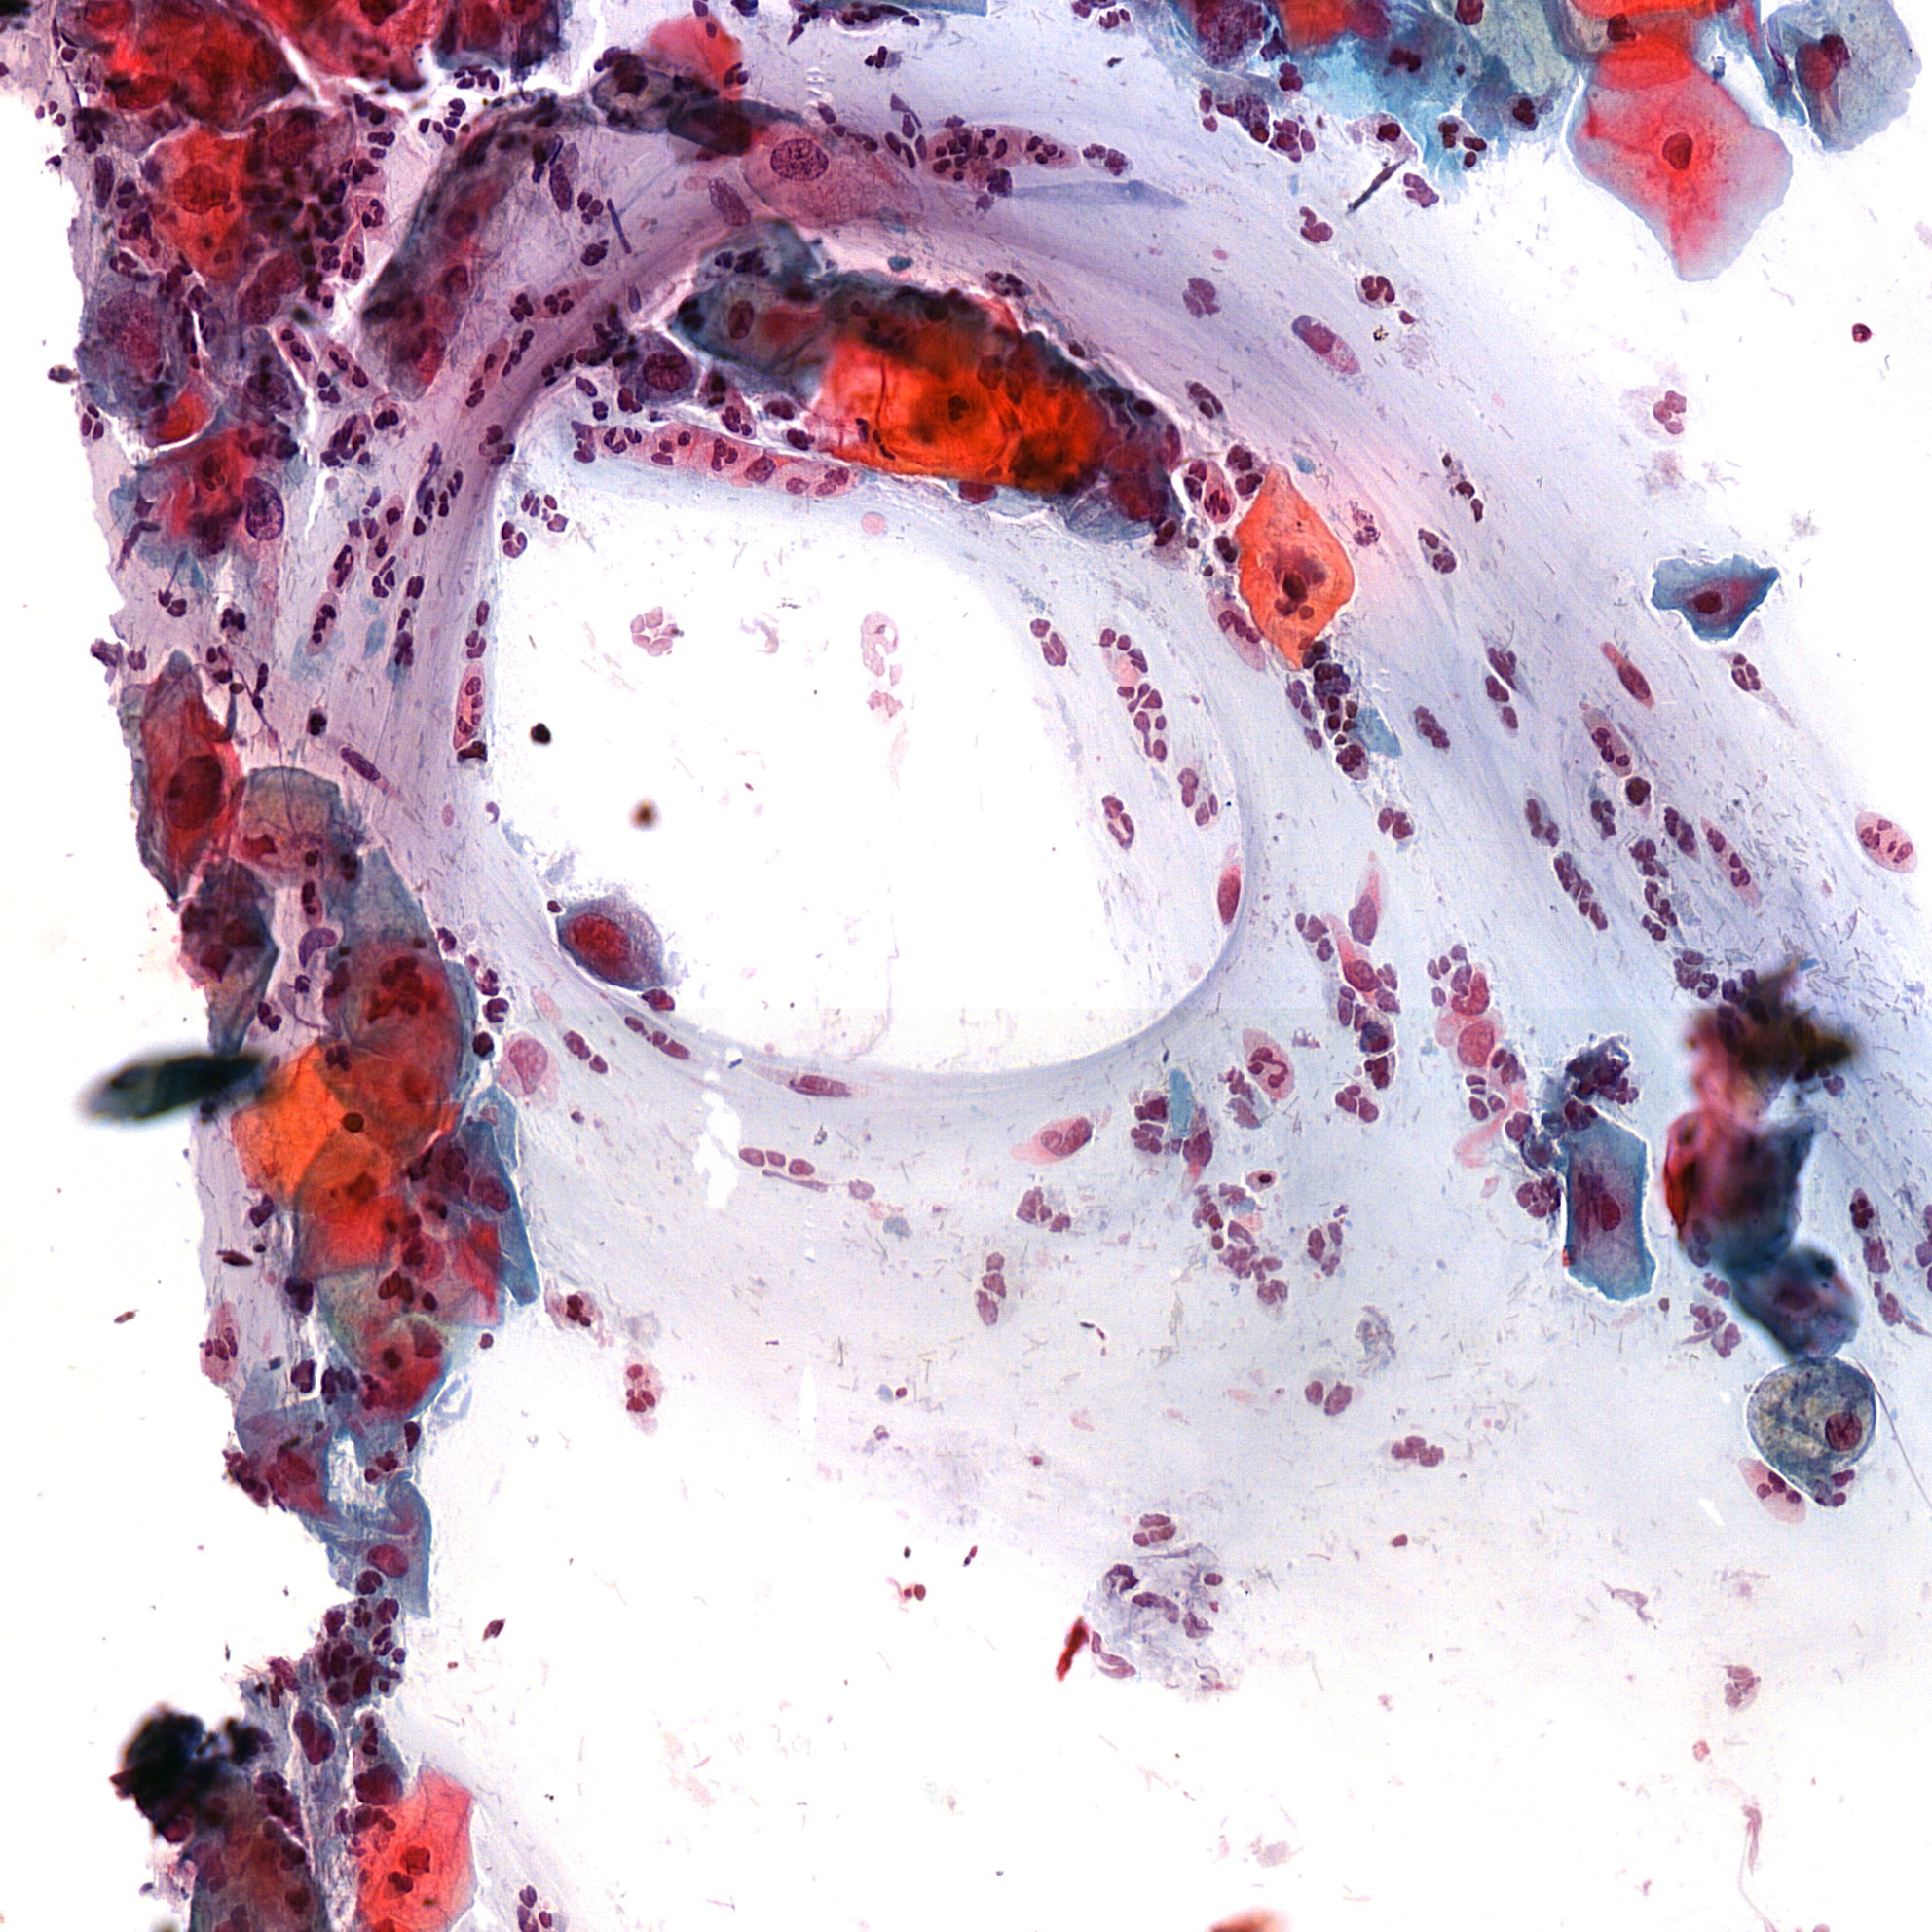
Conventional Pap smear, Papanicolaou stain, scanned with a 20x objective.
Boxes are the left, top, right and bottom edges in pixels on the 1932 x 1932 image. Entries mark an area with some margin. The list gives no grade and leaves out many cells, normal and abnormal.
1. Abnormal epithelial cells: left=42, top=592, right=281, bottom=933